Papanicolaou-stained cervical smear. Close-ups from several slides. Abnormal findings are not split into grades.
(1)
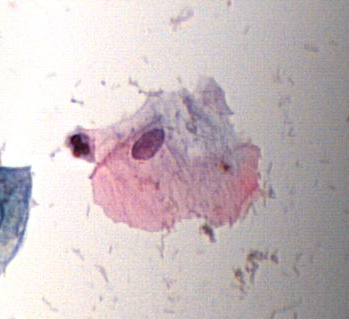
Seen here: normal cells (NILM).
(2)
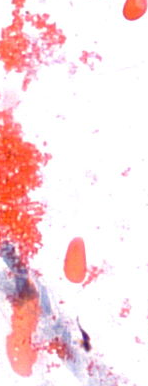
Unsuitable for assessment.
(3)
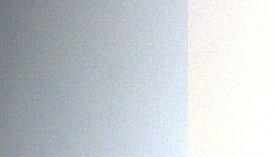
Classified as unsuitable for assessment.
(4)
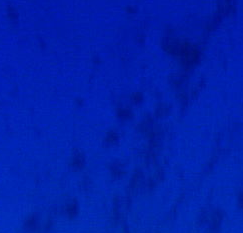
Seen here: unsuitable for assessment.
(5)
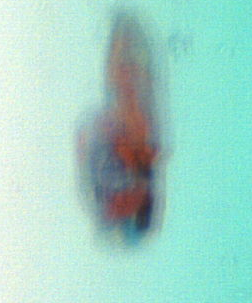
Unsuitable for assessment.
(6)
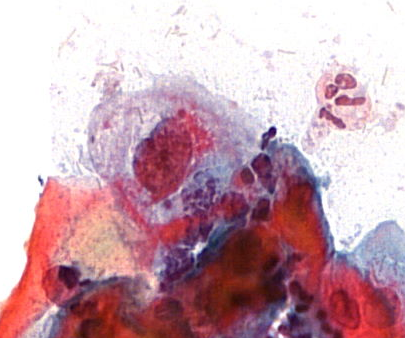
Interpretation: epithelial cell abnormality.
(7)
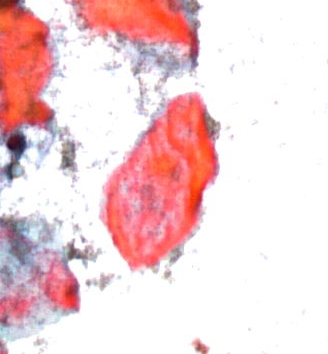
Classified as unsuitable for assessment.
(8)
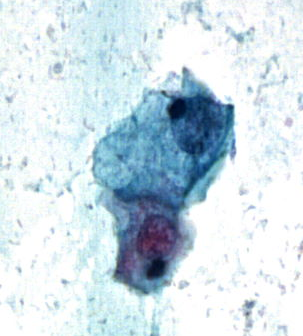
Seen here: epithelial cell abnormality.